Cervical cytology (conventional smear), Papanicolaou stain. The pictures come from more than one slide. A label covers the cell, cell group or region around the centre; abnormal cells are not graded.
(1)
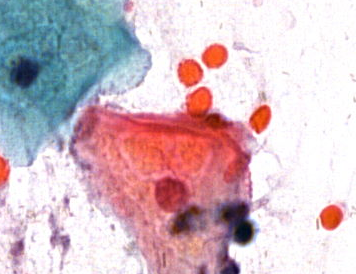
Classified as negative for intraepithelial lesion or malignancy (NILM).
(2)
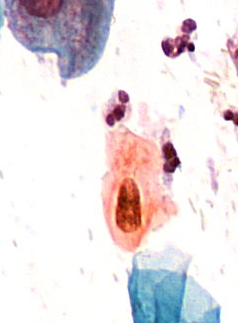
Classified as negative for intraepithelial lesion or malignancy (NILM).